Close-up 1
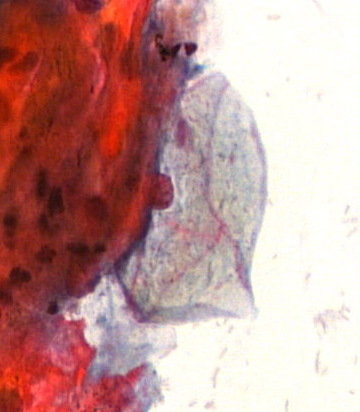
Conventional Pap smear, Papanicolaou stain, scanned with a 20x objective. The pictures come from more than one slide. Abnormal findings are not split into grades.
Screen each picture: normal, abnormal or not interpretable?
Not suitable for evaluation.
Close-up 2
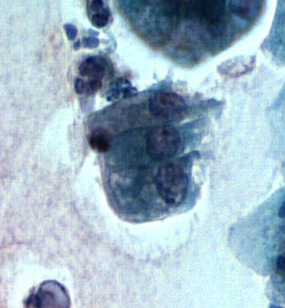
Read as normal, NILM.
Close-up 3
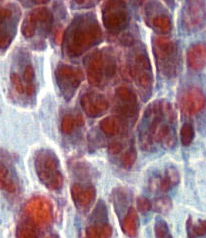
Interpretation: normal, NILM.
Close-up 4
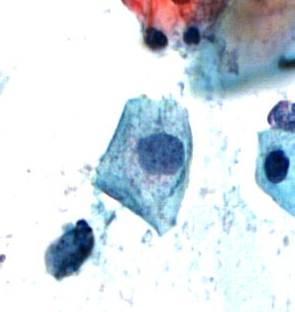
Classified as abnormal cells (epithelial cell abnormality).
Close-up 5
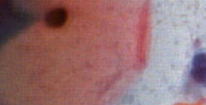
Not suitable for evaluation.
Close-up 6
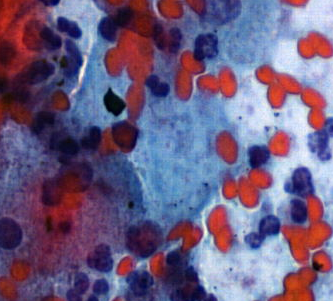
Interpretation: not suitable for evaluation.
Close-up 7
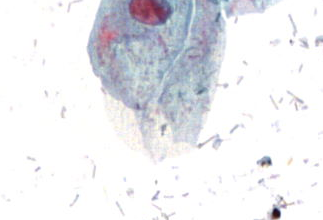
Interpretation: not suitable for evaluation.
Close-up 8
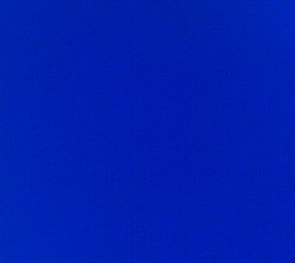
Seen here: not suitable for evaluation.